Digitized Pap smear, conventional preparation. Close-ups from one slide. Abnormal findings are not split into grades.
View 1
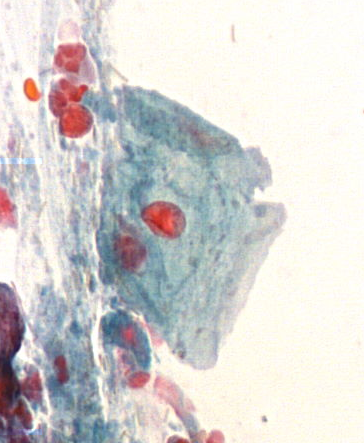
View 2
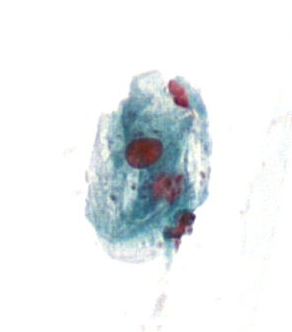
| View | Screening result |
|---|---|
| 1 | negative for intraepithelial lesion or malignancy (NILM) |
| 2 | abnormal epithelial cells |